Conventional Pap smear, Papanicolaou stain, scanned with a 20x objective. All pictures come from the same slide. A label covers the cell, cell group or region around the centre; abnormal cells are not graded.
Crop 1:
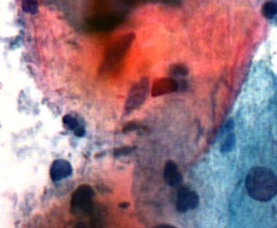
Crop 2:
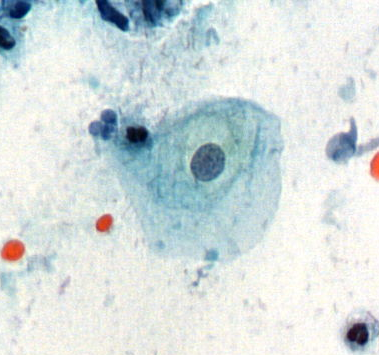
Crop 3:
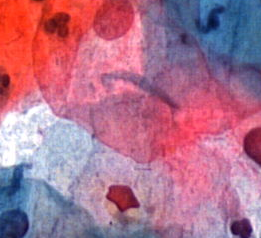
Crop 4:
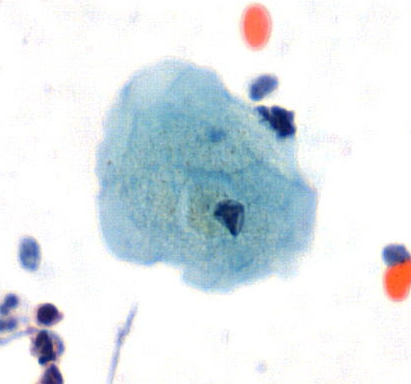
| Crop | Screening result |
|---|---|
| 1 | normal cells (NILM) |
| 2 | normal cells (NILM) |
| 3 | not interpretable |
| 4 | normal cells (NILM) |